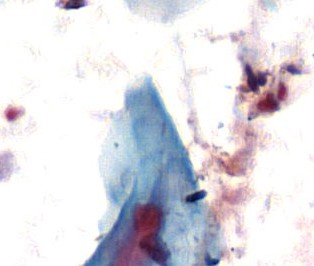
Papanicolaou-stained cervical smear.
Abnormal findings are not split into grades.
{"screening_result": "not interpretable"}